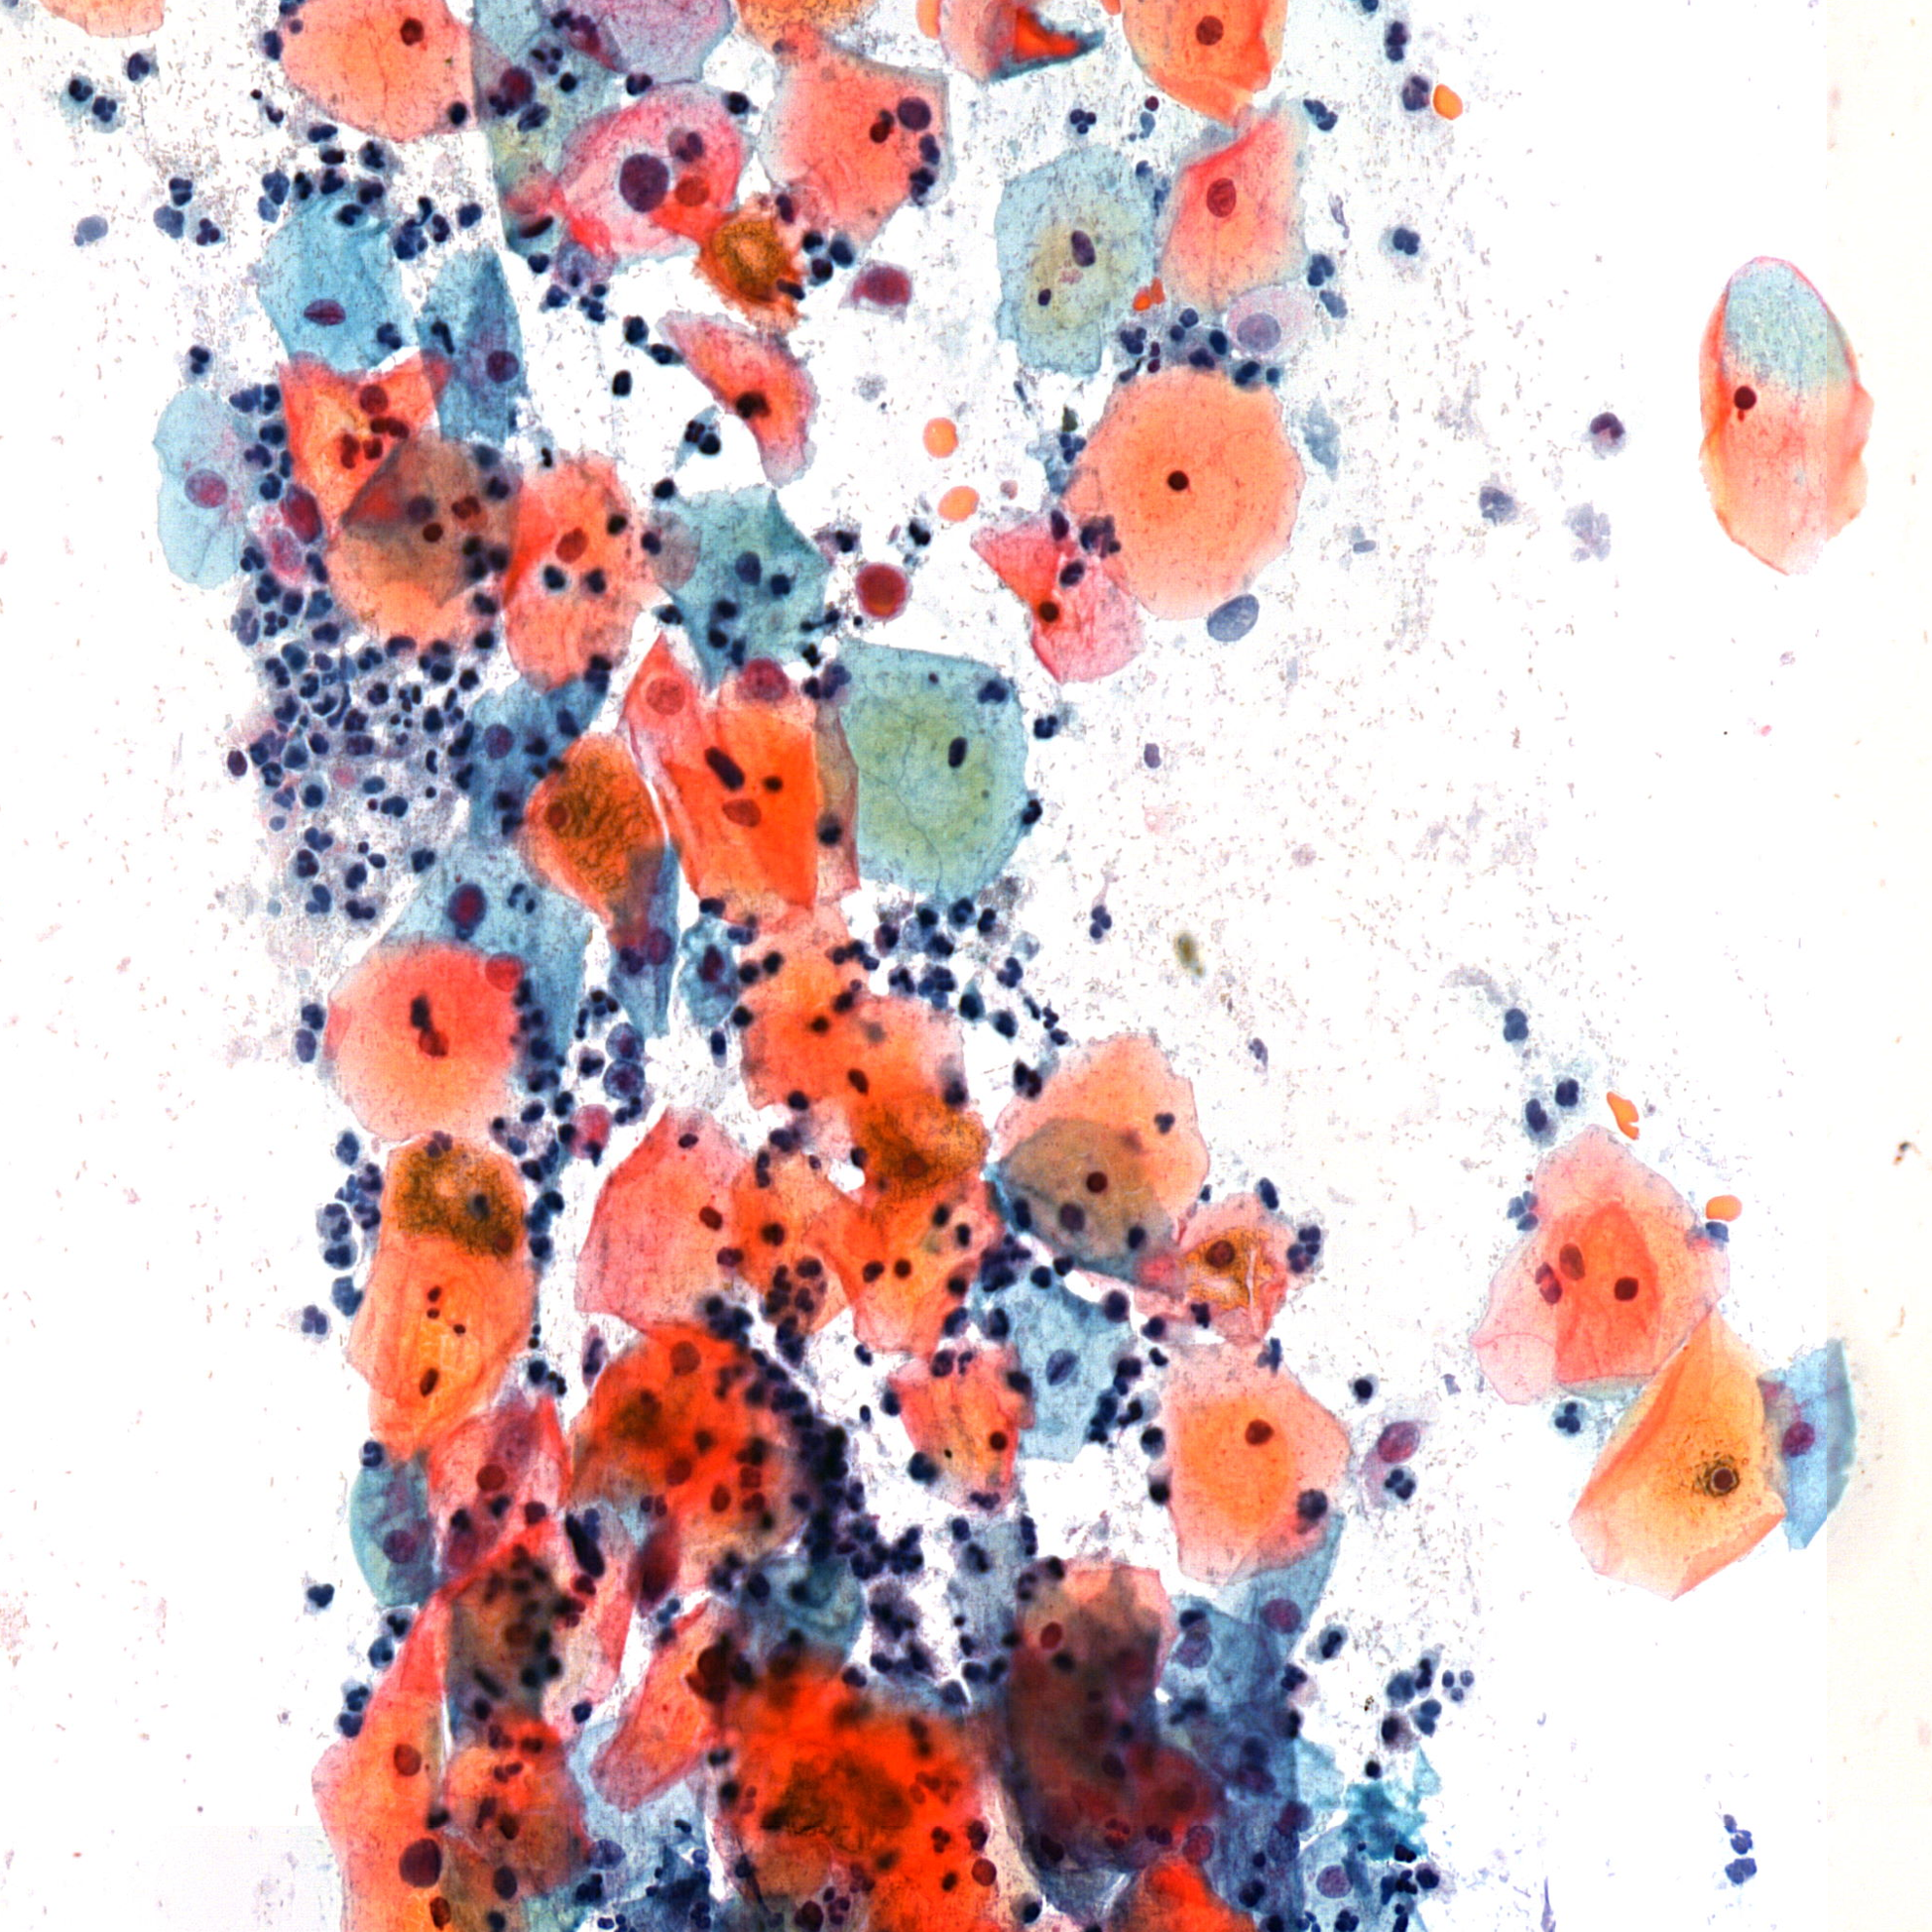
Cervical cytology (conventional smear), Papanicolaou stain.
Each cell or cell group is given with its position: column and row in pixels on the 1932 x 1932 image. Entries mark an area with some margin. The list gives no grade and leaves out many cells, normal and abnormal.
No epithelial abnormality (NILM): column 1082, row 258; column 226, row 484; column 1072, row 622; column 920, row 776; column 1075, row 1188; column 1056, row 1373; column 1828, row 1442; column 402, row 1528
Not suitable for evaluation: column 506, row 1874